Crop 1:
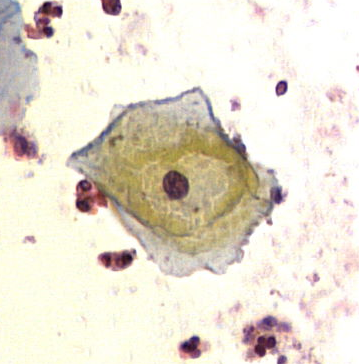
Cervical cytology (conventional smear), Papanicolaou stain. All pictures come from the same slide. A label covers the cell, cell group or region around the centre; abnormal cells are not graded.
Interpretation: normal, NILM.
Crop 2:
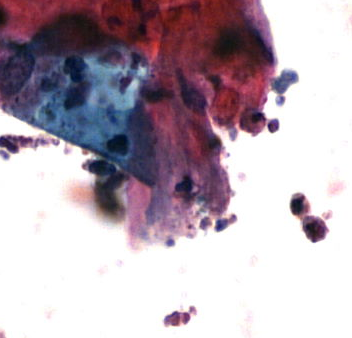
Read as normal, NILM.
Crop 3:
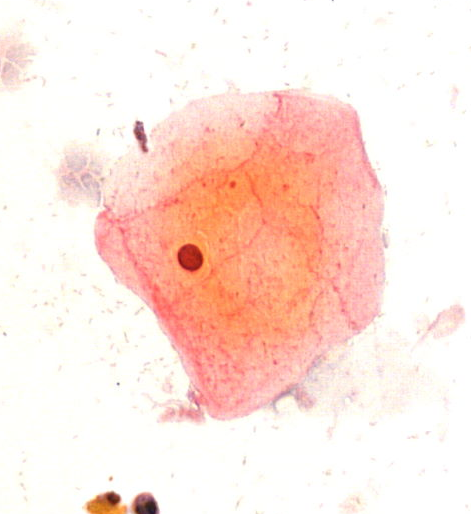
Normal, NILM.